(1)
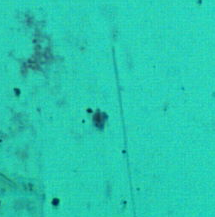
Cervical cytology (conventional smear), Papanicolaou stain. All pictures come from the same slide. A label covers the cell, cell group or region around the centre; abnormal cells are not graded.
Not suitable for evaluation.
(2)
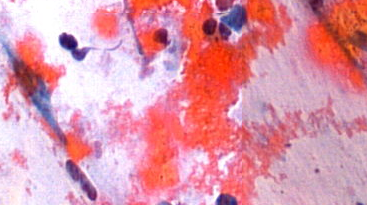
Read as not suitable for evaluation.
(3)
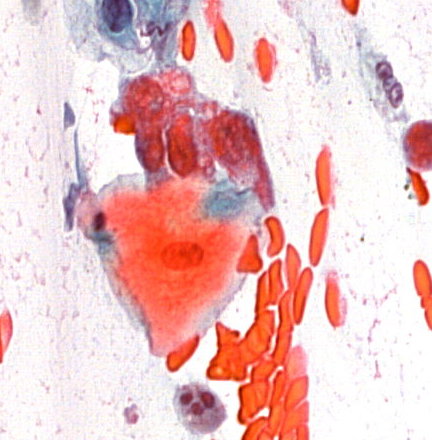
Normal, NILM.